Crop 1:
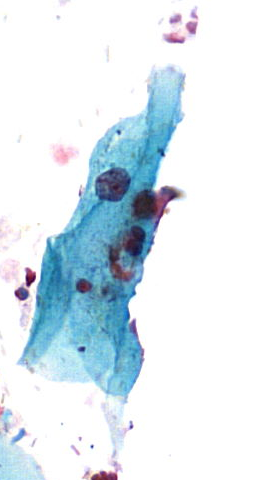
Conventional Pap smear, Papanicolaou stain, scanned with a 20x objective.
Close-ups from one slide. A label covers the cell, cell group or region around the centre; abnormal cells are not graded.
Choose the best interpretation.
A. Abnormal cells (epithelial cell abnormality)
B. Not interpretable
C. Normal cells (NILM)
C. Normal cells (NILM)
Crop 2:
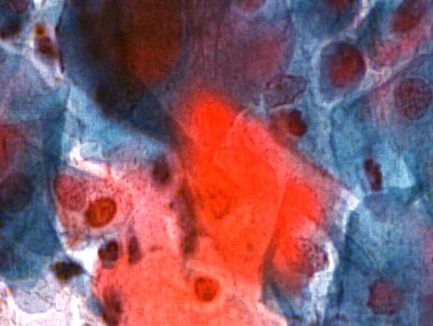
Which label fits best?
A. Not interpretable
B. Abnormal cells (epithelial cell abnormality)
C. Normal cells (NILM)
C. Normal cells (NILM)
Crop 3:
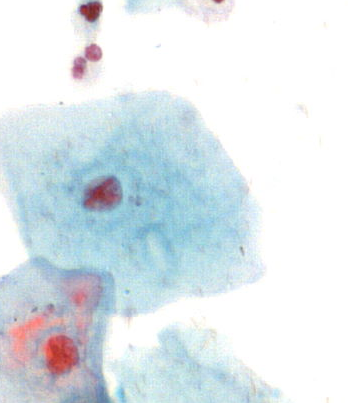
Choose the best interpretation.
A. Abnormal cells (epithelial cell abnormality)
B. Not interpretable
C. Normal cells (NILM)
C. Normal cells (NILM)